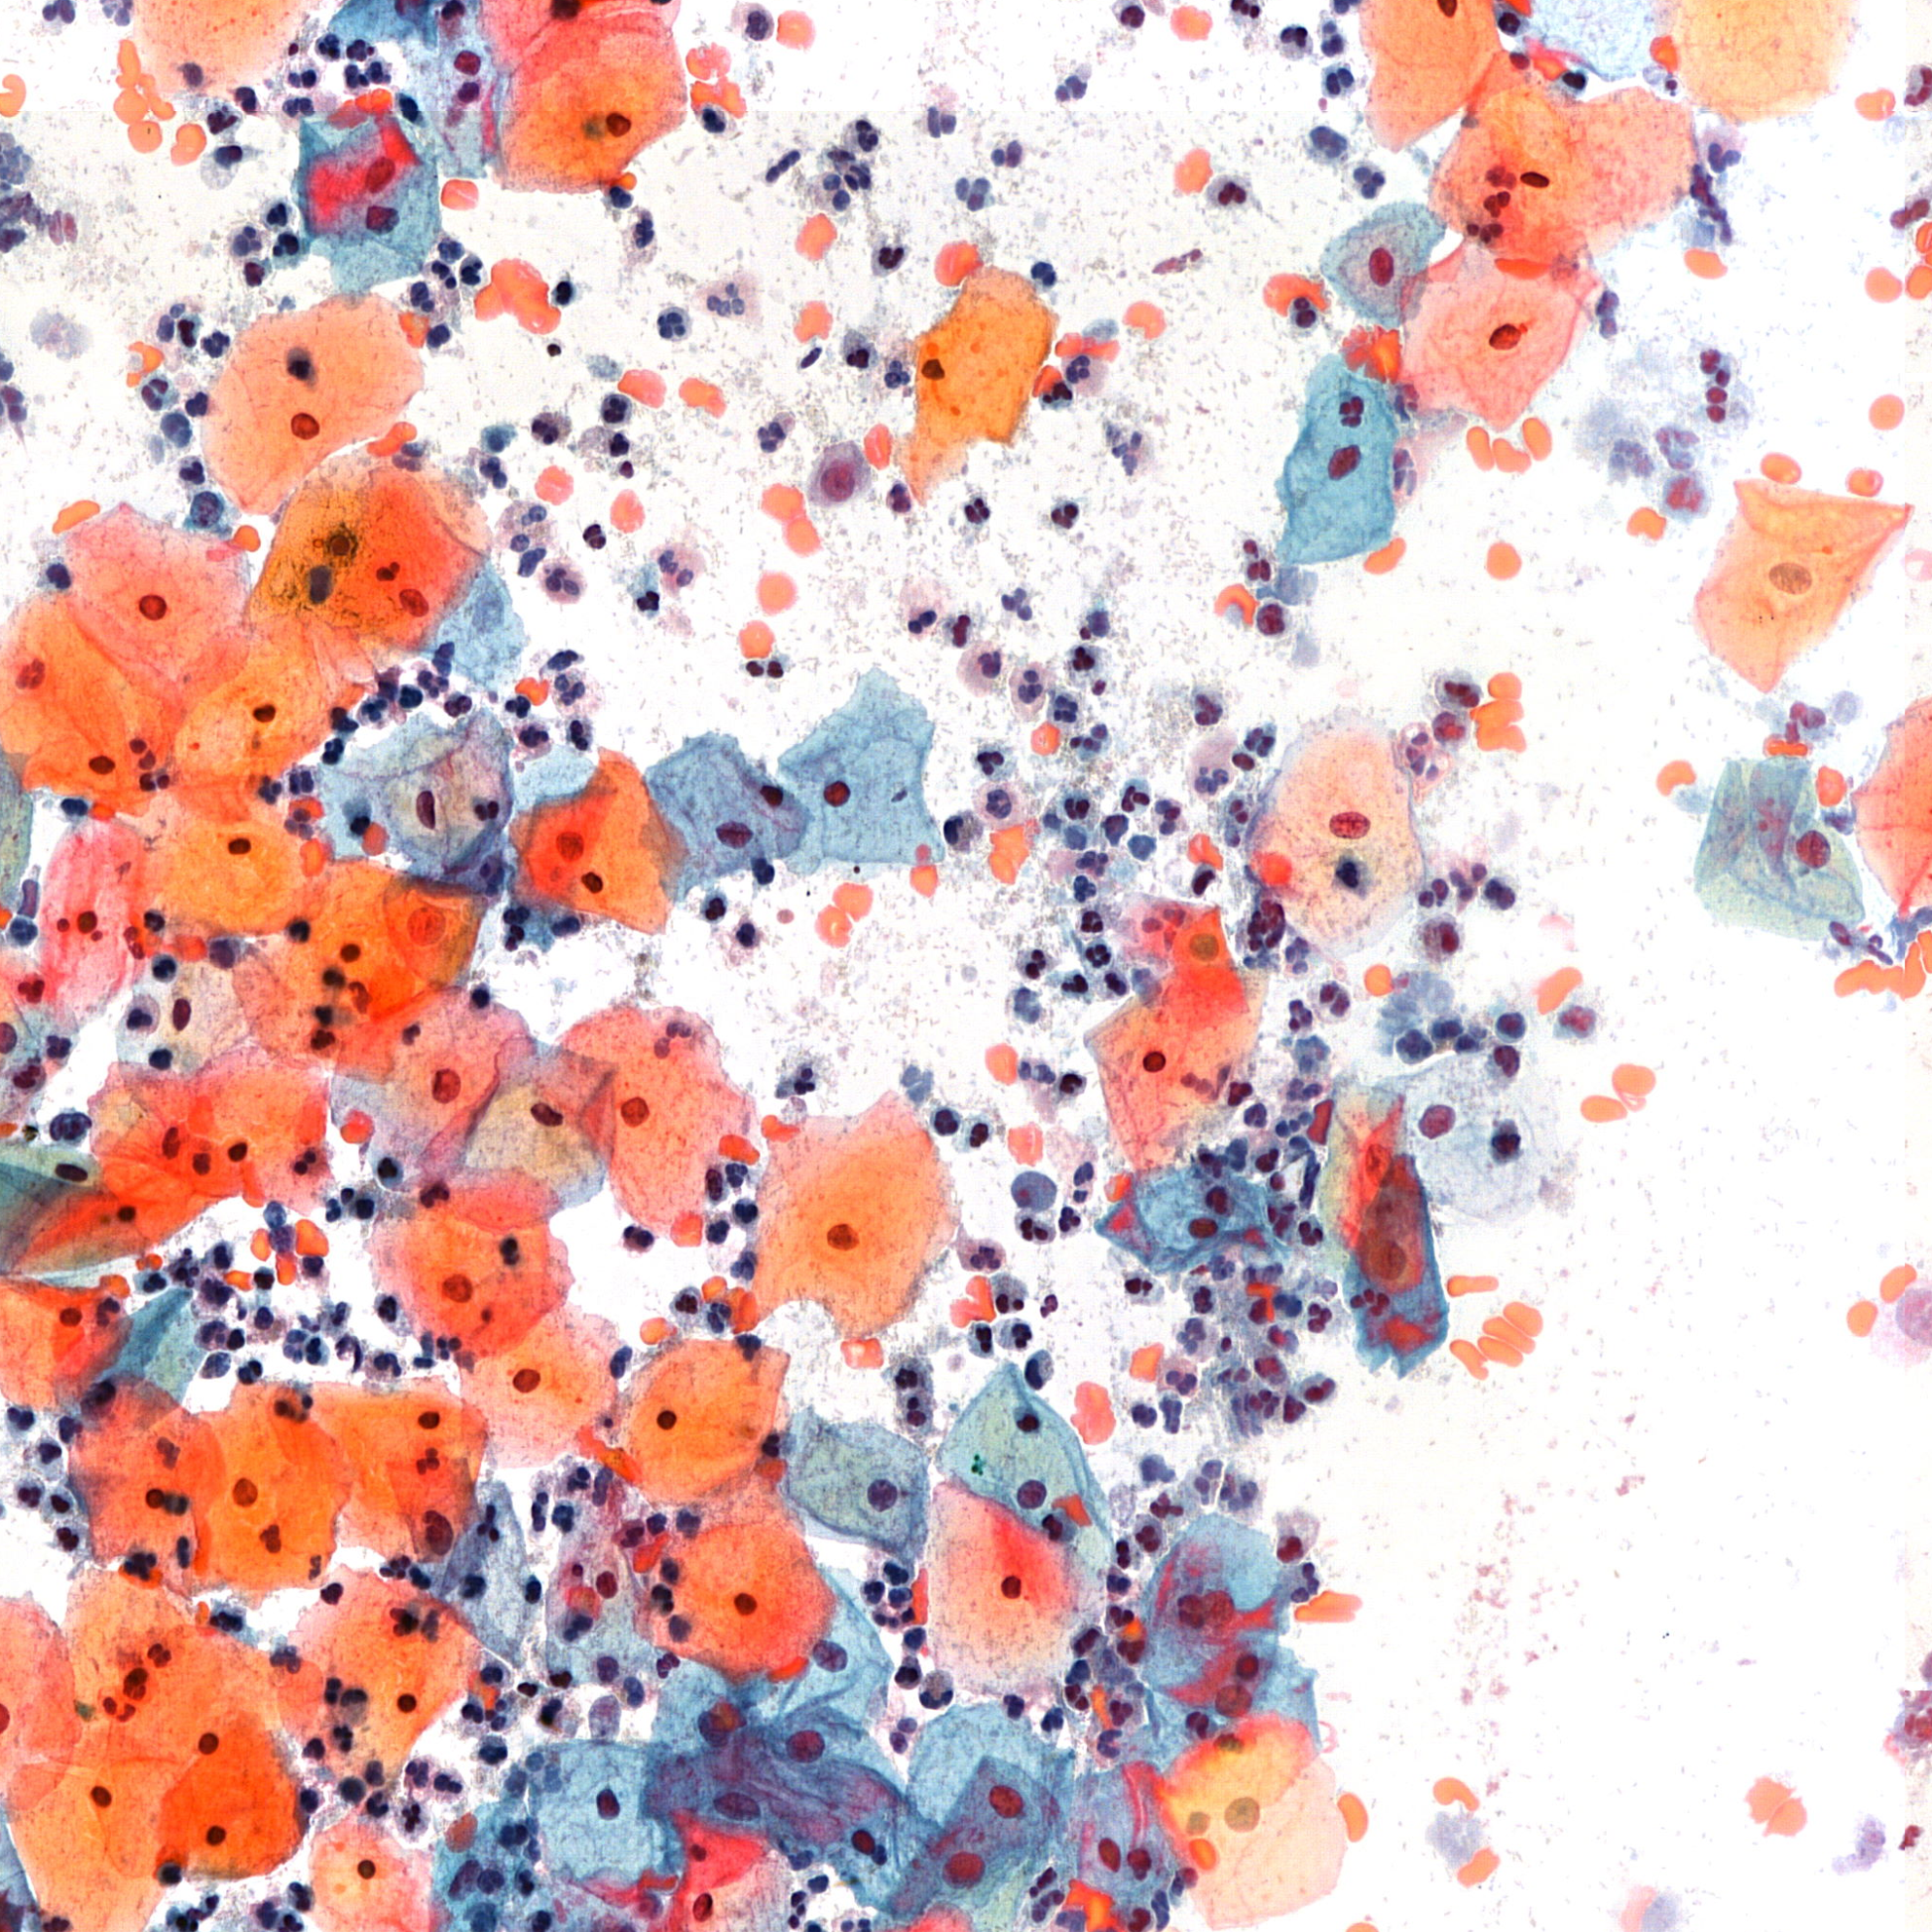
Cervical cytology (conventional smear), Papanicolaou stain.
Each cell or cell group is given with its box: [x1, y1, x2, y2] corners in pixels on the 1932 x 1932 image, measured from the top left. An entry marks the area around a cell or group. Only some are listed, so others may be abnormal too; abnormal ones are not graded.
1. Negative for intraepithelial lesion or malignancy (NILM): [860, 1281, 1189, 1634]
2. Negative for intraepithelial lesion or malignancy (NILM): [666, 1328, 1021, 1650]